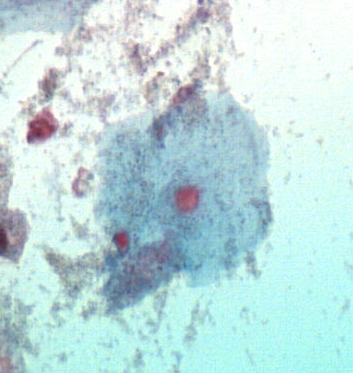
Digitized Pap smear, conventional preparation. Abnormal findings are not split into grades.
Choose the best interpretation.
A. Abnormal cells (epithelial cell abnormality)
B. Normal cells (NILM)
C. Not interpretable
B. Normal cells (NILM)